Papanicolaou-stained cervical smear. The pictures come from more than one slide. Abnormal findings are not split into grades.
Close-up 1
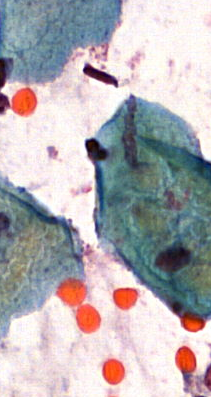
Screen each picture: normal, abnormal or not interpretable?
Interpretation: normal, NILM.
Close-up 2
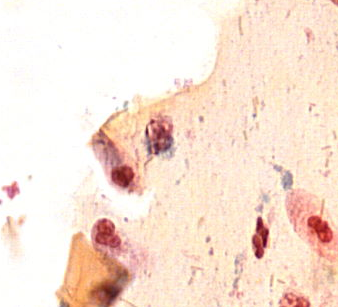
Read as epithelial cell abnormality.